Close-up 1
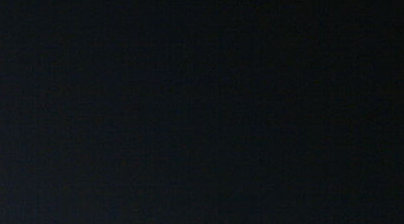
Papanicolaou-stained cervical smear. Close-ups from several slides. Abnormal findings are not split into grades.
Seen here: not interpretable.
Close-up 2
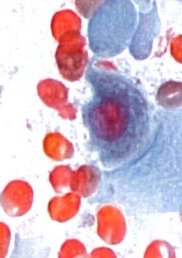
Seen here: normal, NILM.
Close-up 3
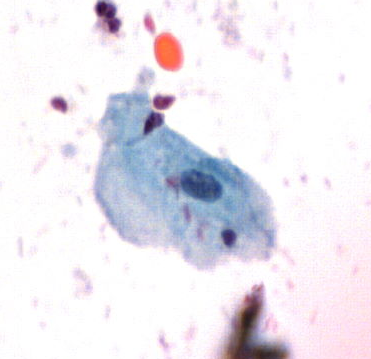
Normal, NILM.
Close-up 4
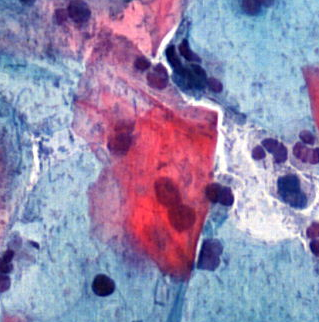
Interpretation: normal, NILM.
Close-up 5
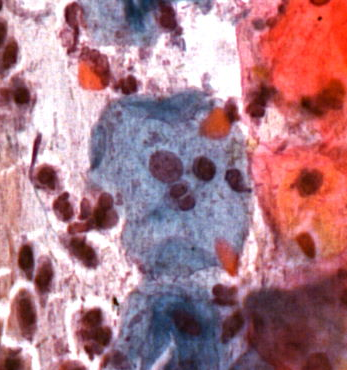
Normal, NILM.